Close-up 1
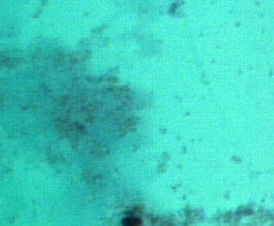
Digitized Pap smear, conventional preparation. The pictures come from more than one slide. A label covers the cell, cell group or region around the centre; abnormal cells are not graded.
{"screening_result": "not interpretable"}
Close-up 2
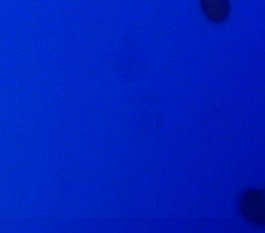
{"screening_result": "not interpretable"}
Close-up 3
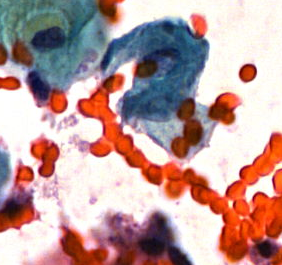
{"screening_result": "normal cells (NILM)"}
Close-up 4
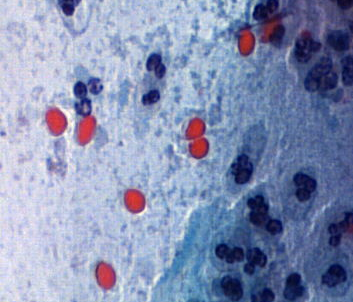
{"screening_result": "not interpretable"}
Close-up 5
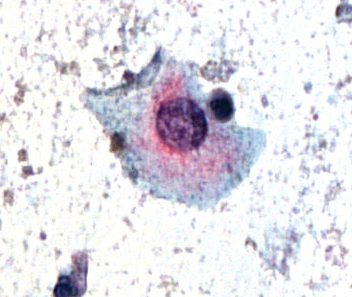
{"screening_result": "abnormal cells (epithelial cell abnormality)"}